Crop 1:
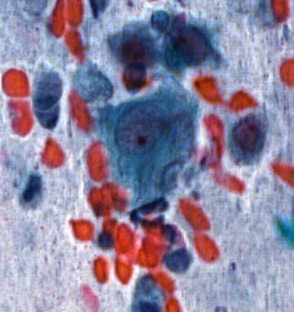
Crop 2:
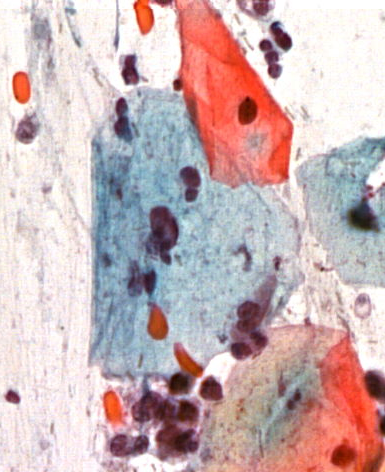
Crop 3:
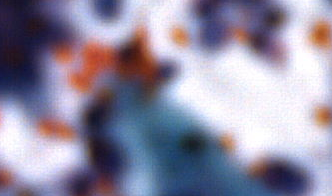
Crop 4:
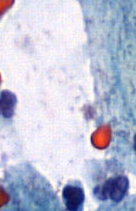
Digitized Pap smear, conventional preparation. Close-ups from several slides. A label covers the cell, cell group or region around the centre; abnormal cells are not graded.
Crop 1: not interpretable
Crop 2: no epithelial abnormality (NILM)
Crop 3: not interpretable
Crop 4: not interpretable